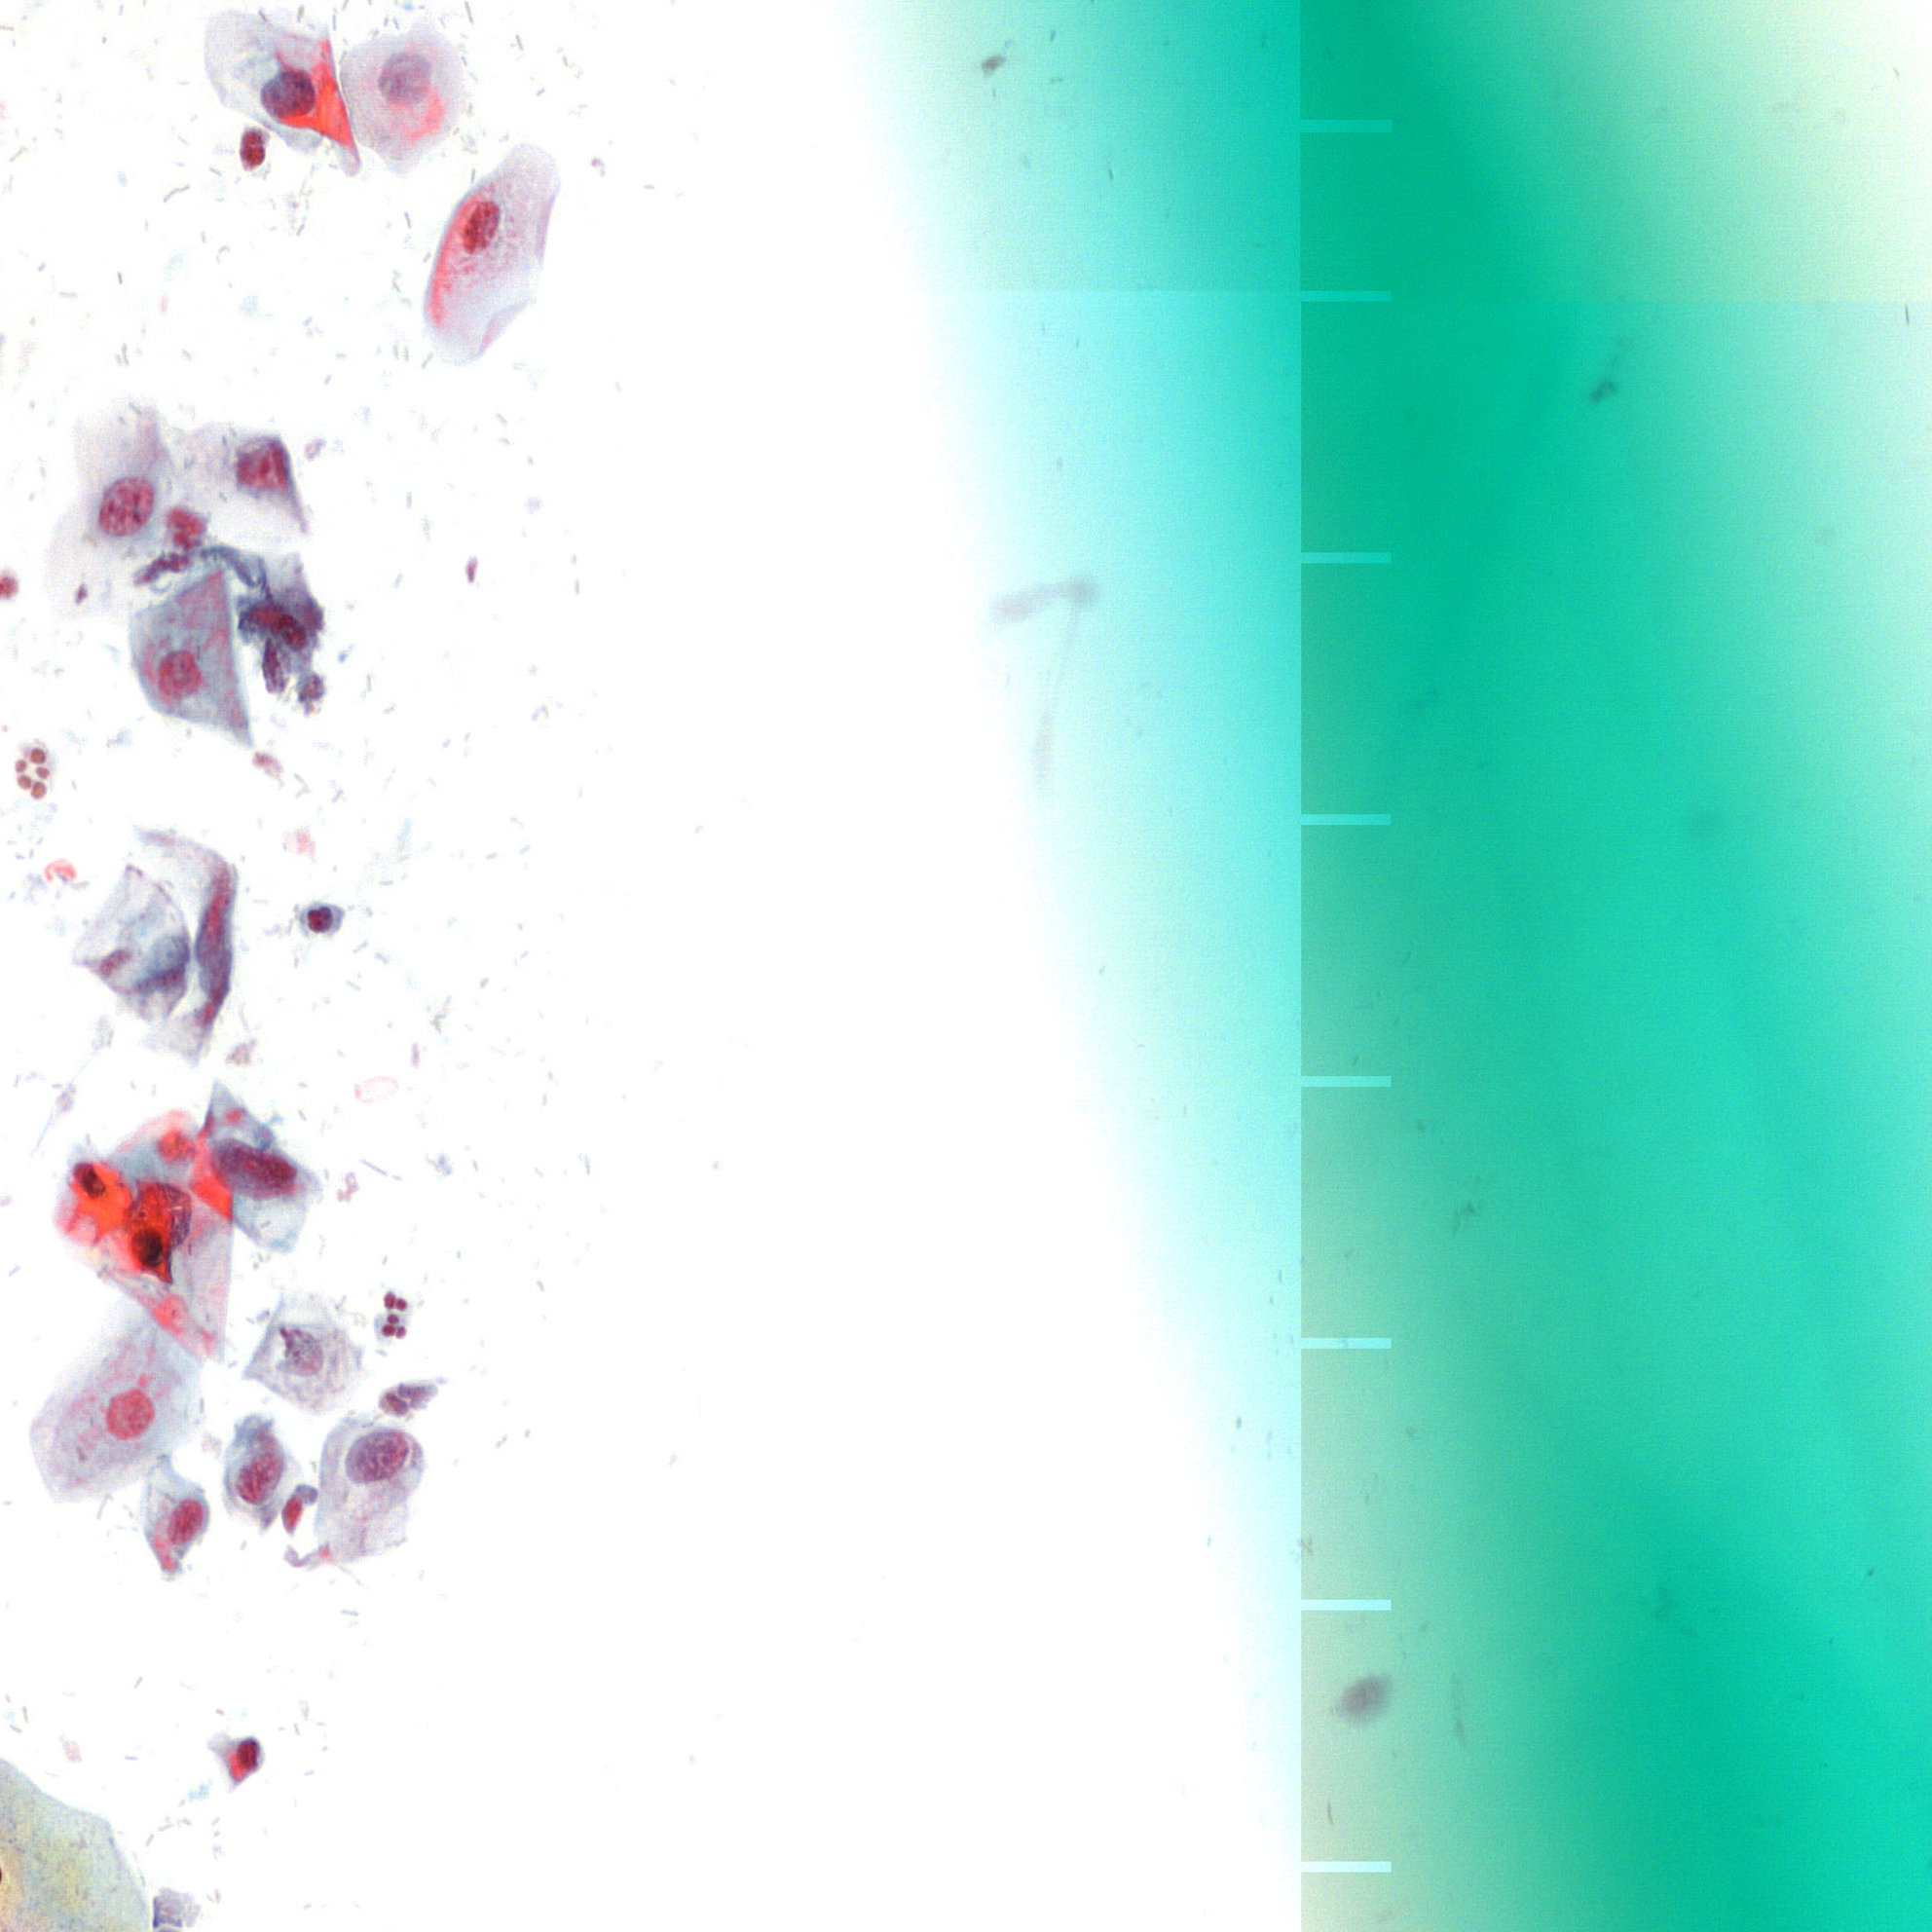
Conventional Pap smear, Papanicolaou stain, scanned with a 20x objective.
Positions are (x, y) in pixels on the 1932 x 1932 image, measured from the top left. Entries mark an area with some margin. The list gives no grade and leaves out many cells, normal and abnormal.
1. Abnormal cells (epithelial cell abnormality): (337, 75)
2. No epithelial abnormality (NILM): (485, 251)
3. Abnormal cells (epithelial cell abnormality): (120, 1220)
4. Unsuitable for assessment: (1667, 1843)